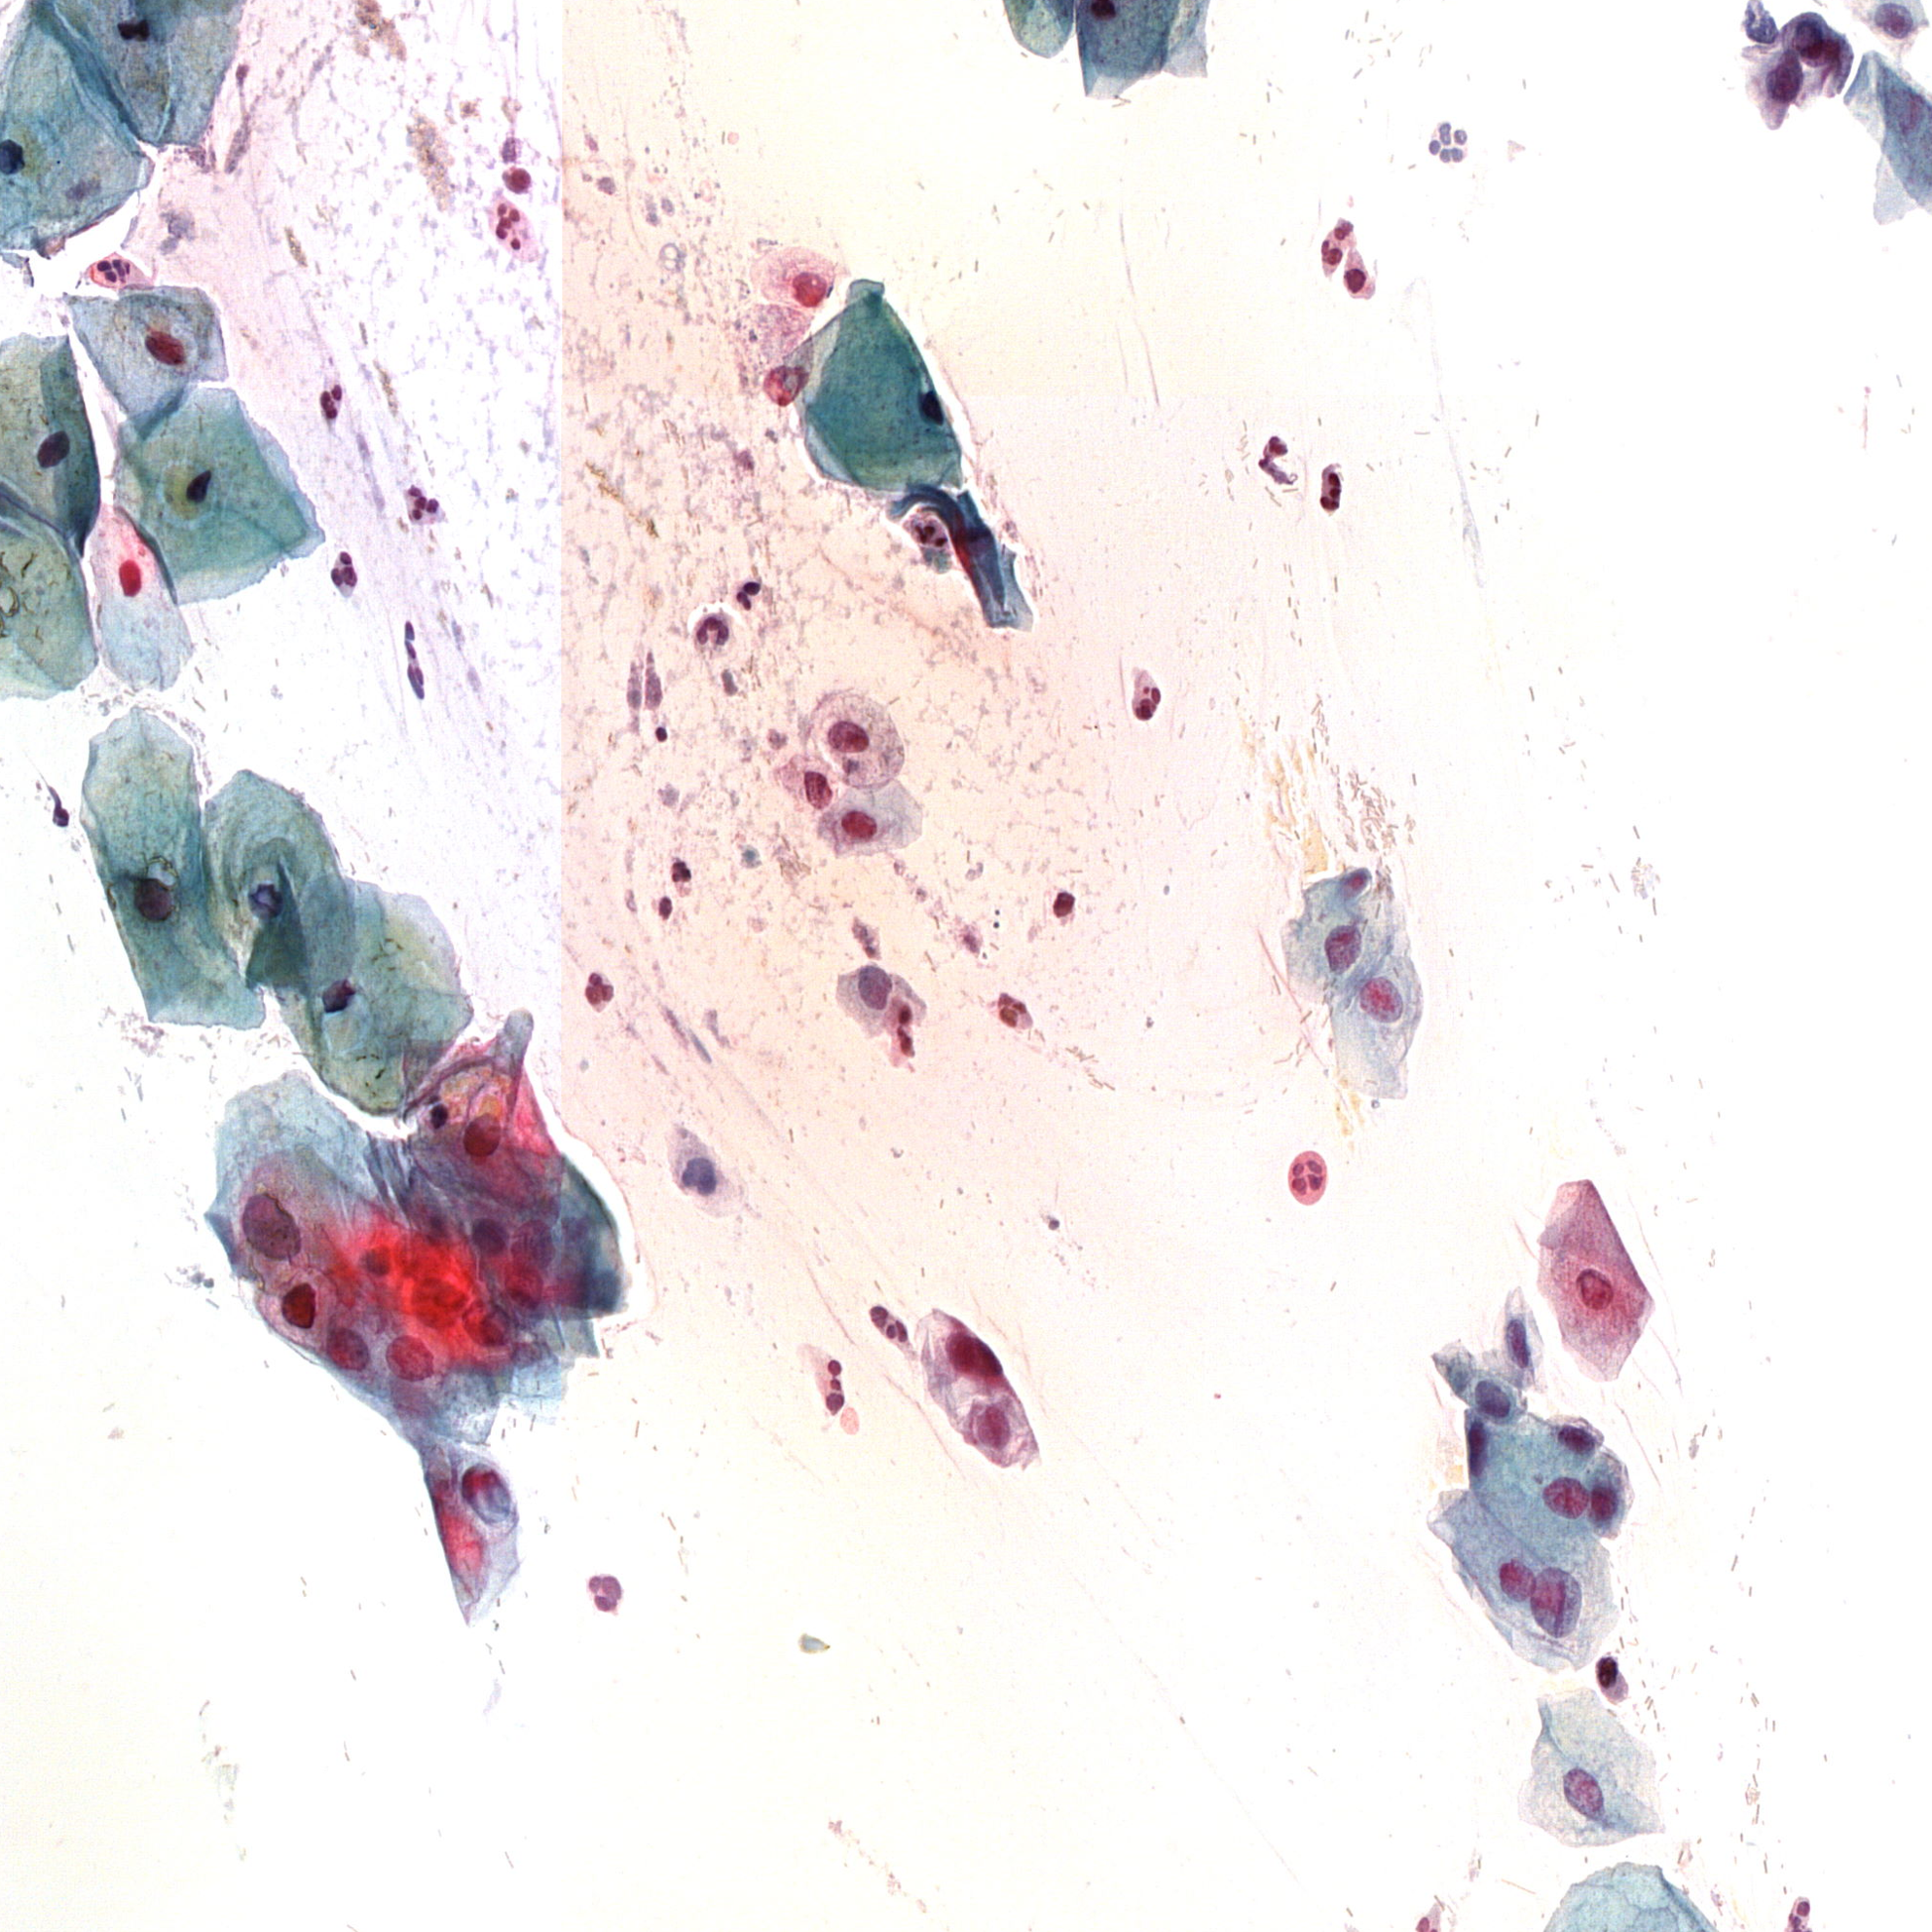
Digitized Pap smear, conventional preparation.
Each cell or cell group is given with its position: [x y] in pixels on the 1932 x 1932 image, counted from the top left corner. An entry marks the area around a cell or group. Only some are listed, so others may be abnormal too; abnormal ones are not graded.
- [1903 128]: abnormal cells (epithelial cell abnormality)
- [62 172]: not interpretable
- [875 403]: normal cells (NILM)
- [1589 1275]: normal cells (NILM)
- [974 1398]: abnormal cells (epithelial cell abnormality)
- [1536 1472]: abnormal cells (epithelial cell abnormality)